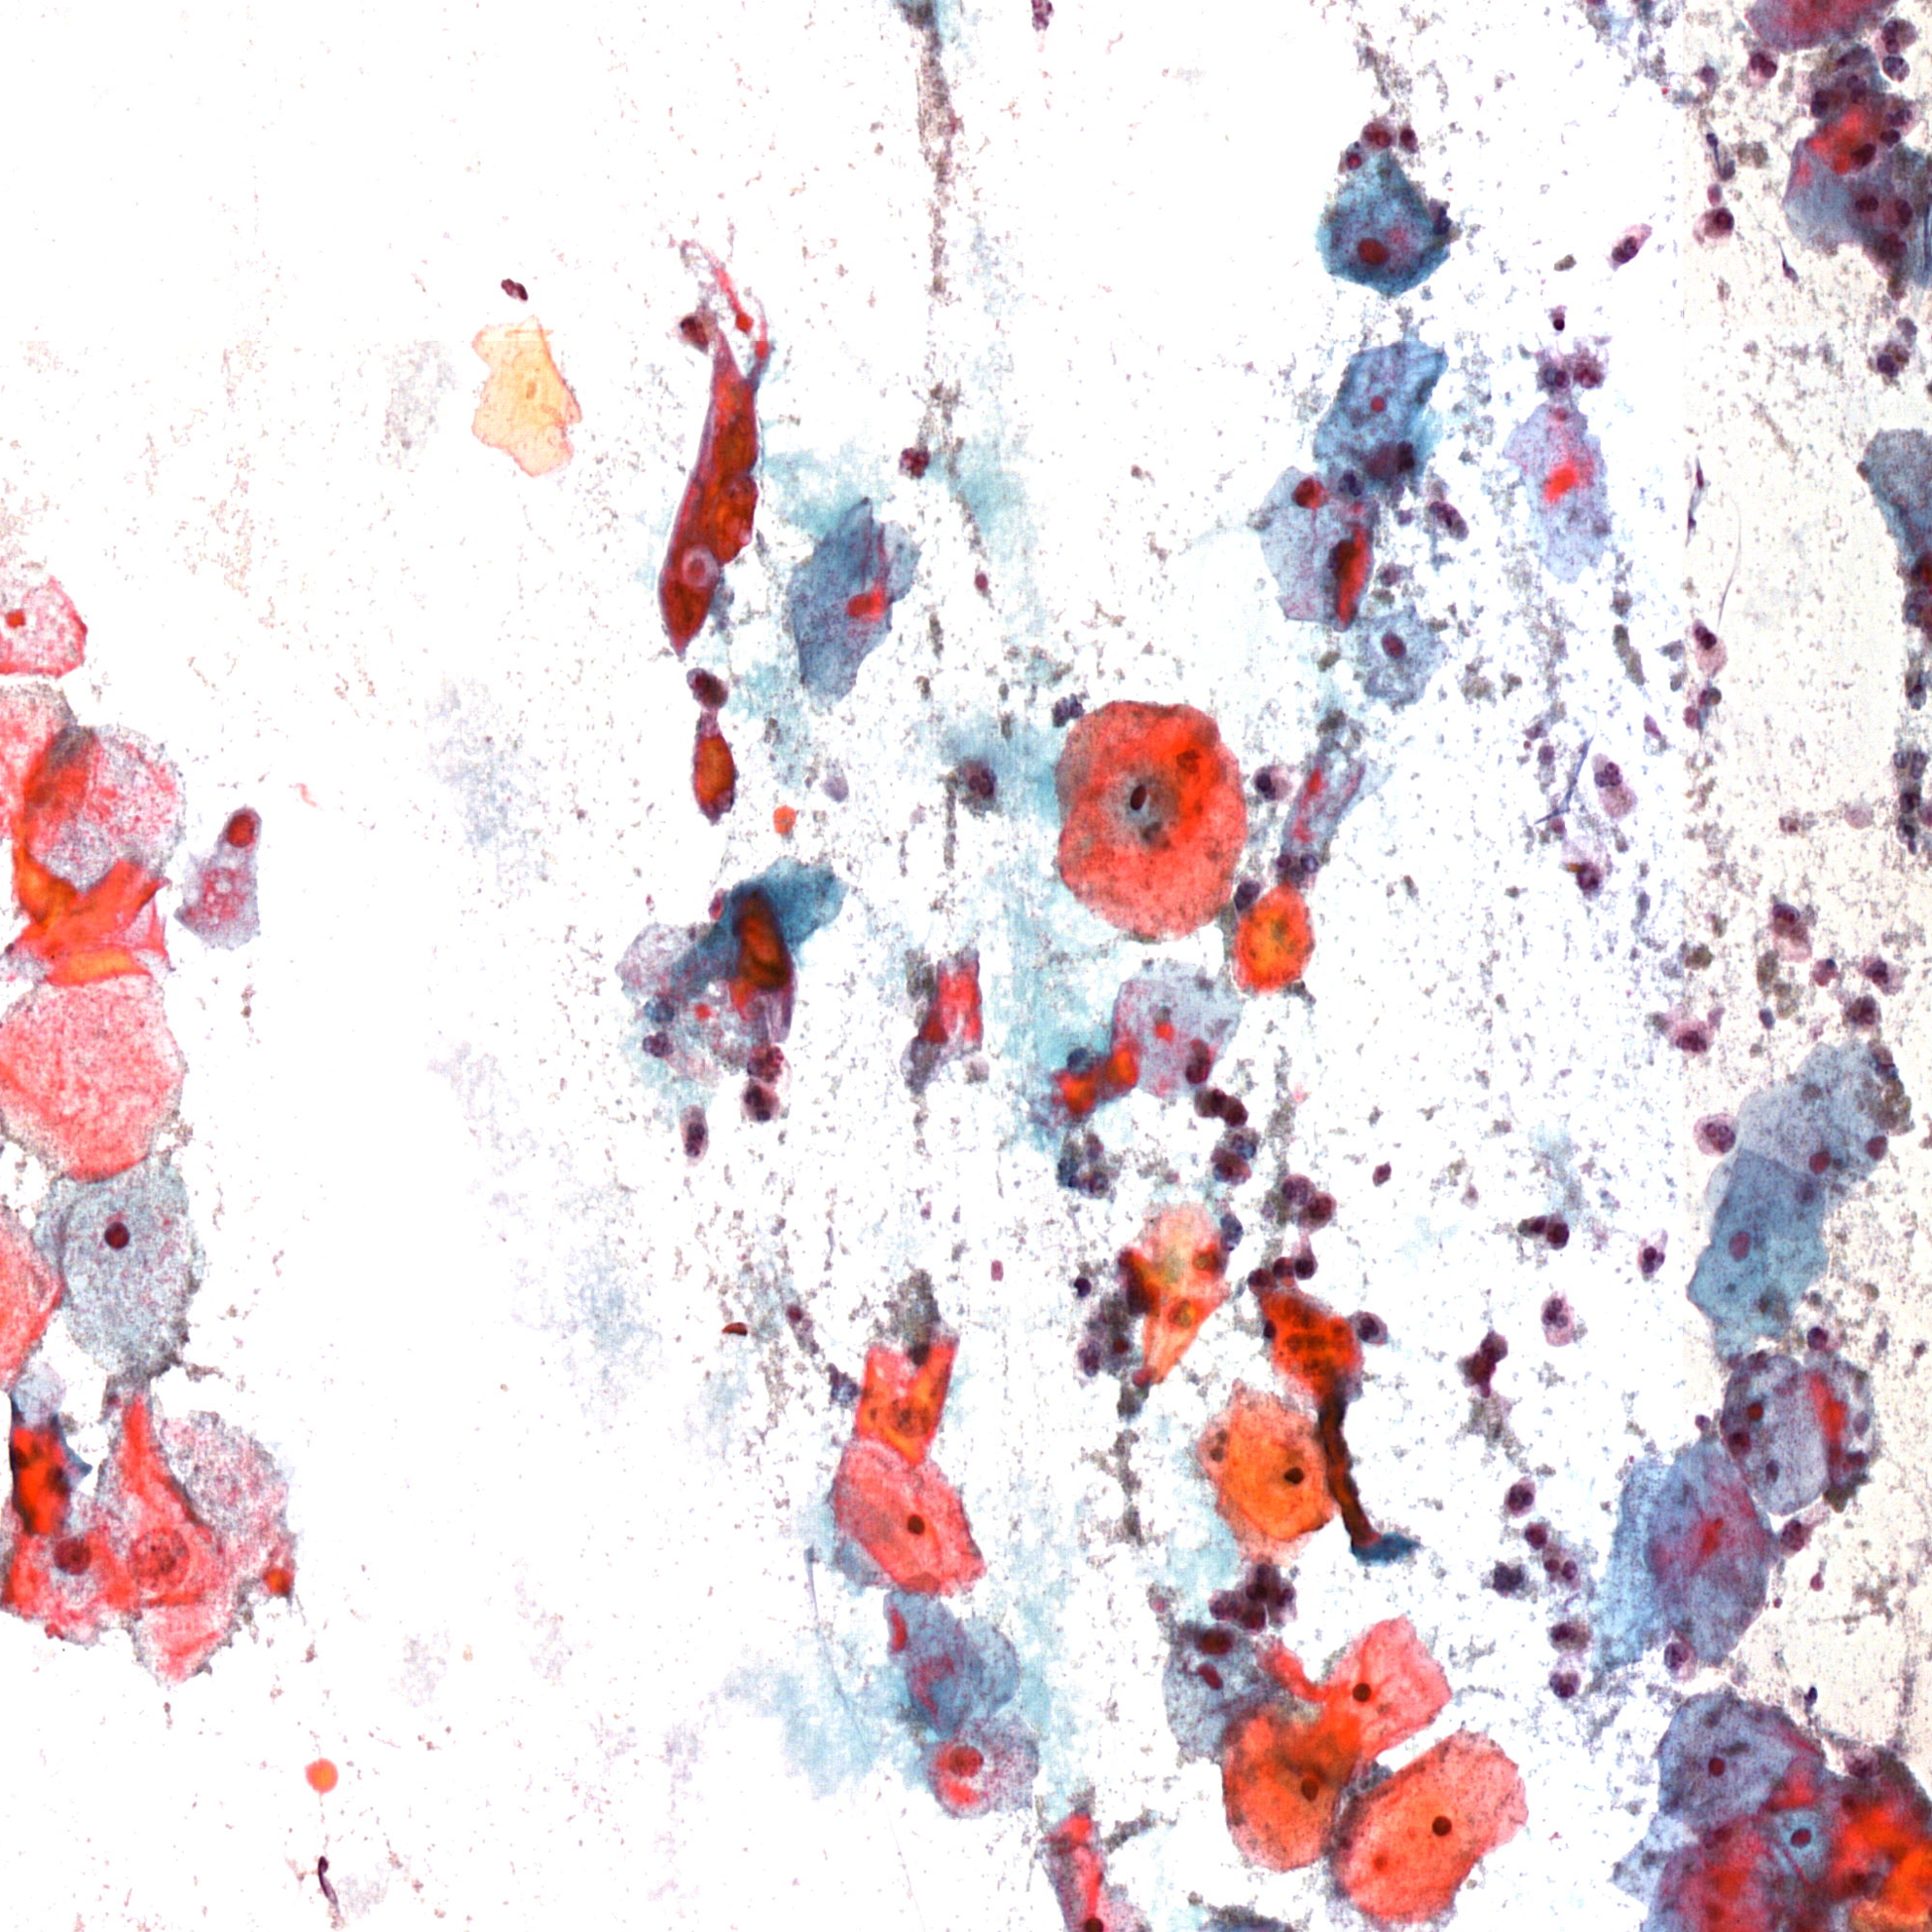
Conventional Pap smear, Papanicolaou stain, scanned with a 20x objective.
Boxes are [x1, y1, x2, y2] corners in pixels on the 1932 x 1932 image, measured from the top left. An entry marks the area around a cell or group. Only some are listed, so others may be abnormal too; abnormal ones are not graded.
1. Normal cells (NILM): [392, 240, 669, 556]
2. Not interpretable: [861, 666, 1104, 887]
3. Not interpretable: [0, 931, 273, 1272]
4. Normal cells (NILM): [736, 1239, 1075, 1708]
5. Normal cells (NILM): [1120, 1534, 1618, 1932]
6. Not interpretable: [1716, 1712, 1932, 1932]